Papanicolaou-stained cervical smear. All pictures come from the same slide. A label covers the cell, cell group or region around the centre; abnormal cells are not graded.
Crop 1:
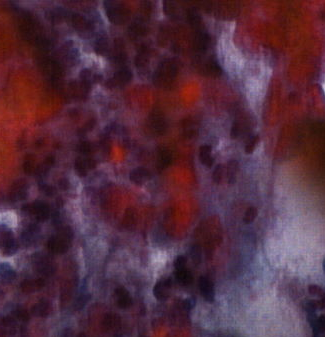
Screening result: not suitable for evaluation
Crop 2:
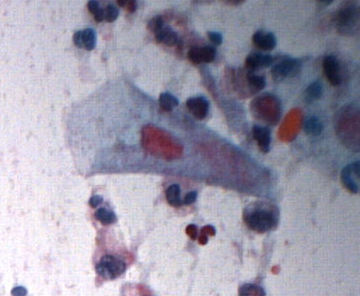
Screening result: not suitable for evaluation
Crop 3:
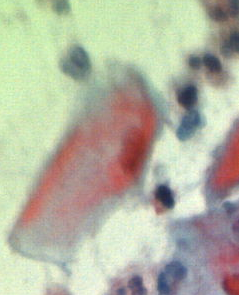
Screening result: not suitable for evaluation
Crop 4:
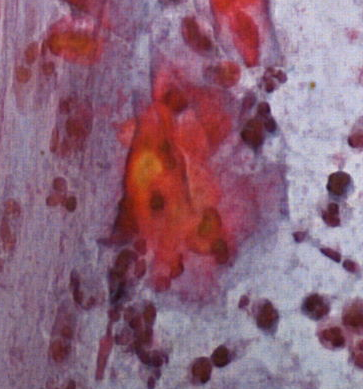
Screening result: not suitable for evaluation